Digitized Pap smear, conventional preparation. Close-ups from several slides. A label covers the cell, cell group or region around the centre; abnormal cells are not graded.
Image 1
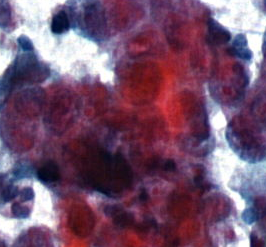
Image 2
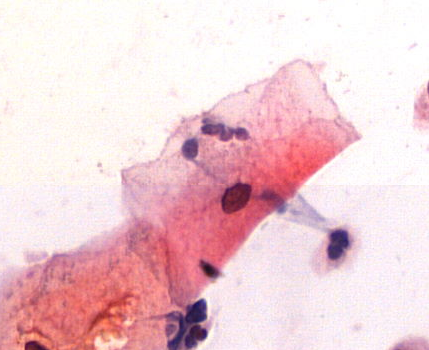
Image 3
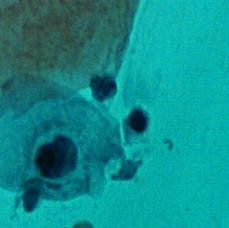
Image 1: abnormal epithelial cells
Image 2: no epithelial abnormality (NILM)
Image 3: unsuitable for assessment